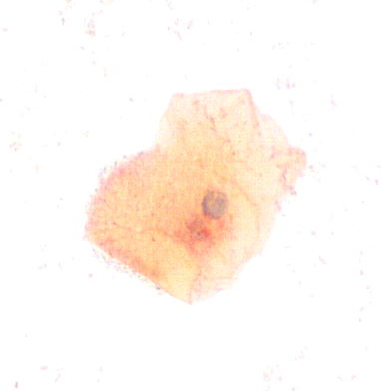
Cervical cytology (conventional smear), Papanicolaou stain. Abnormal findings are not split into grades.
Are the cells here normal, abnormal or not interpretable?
No epithelial abnormality (NILM).